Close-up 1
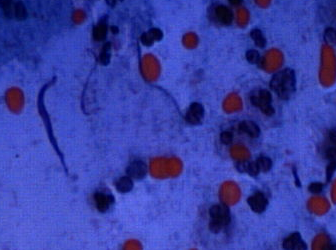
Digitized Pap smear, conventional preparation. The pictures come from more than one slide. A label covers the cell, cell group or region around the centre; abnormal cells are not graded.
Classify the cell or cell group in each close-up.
Seen here: not interpretable.
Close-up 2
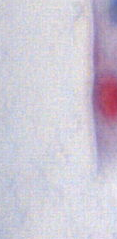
Seen here: not interpretable.
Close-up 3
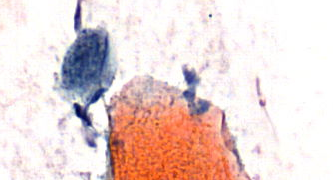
Not interpretable.
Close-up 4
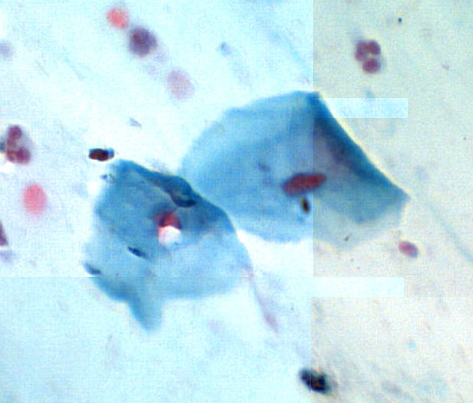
Read as no epithelial abnormality (NILM).
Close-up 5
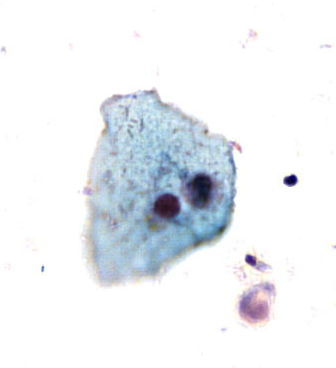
Classified as no epithelial abnormality (NILM).